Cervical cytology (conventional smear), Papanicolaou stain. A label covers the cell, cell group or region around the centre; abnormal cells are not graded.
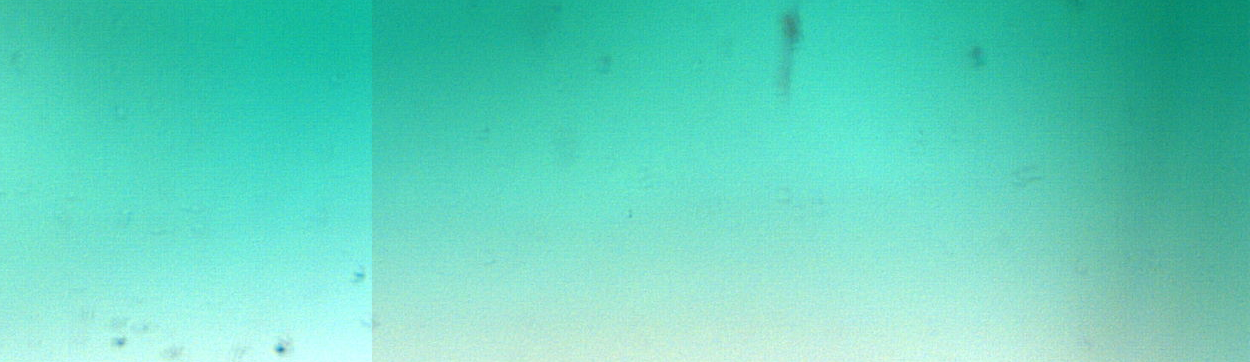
{"screening_result": "not interpretable"}